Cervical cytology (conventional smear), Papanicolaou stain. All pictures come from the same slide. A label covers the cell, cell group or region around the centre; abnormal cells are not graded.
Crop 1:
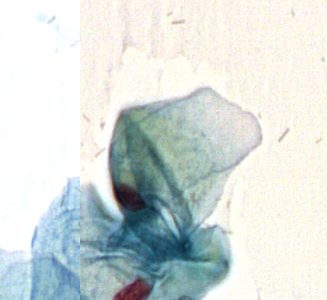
Seen here: no epithelial abnormality (NILM).
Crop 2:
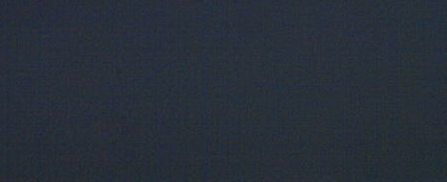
Seen here: not suitable for evaluation.
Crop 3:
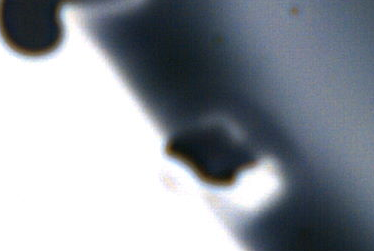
Seen here: not suitable for evaluation.
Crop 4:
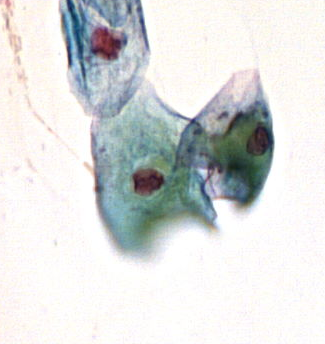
Read as no epithelial abnormality (NILM).
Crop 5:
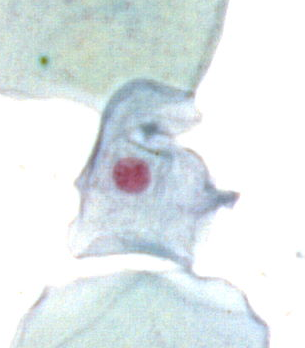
Read as no epithelial abnormality (NILM).
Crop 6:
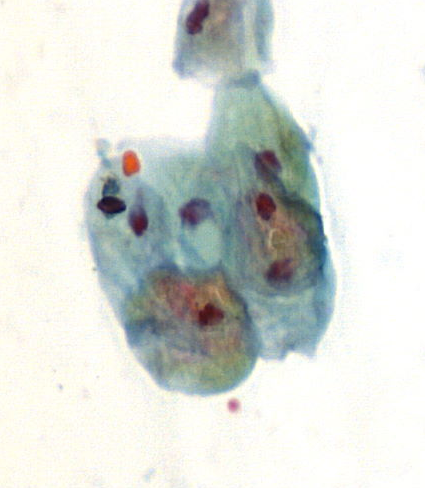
Classified as no epithelial abnormality (NILM).
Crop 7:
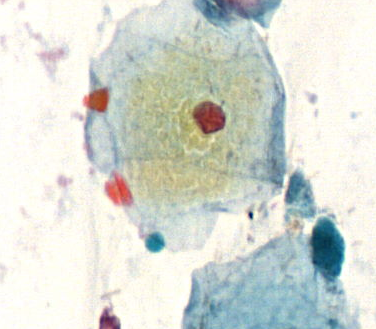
Classified as no epithelial abnormality (NILM).
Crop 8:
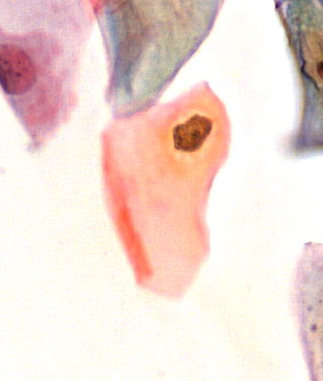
No epithelial abnormality (NILM).